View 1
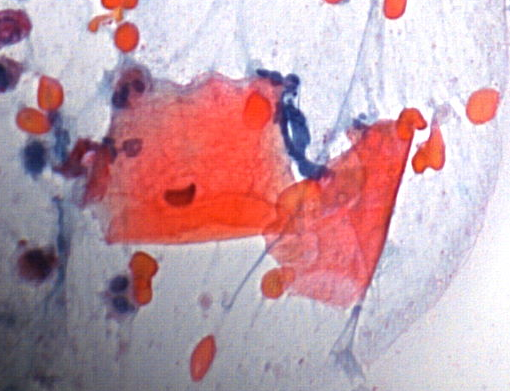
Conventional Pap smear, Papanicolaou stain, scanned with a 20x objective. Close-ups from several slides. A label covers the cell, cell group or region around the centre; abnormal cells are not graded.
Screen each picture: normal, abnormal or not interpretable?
Interpretation: negative for intraepithelial lesion or malignancy (NILM).
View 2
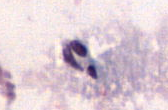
Read as not suitable for evaluation.
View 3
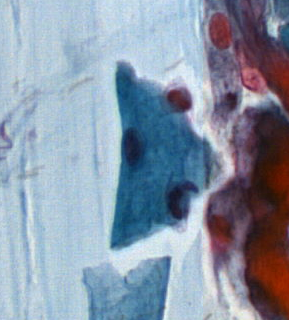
Classified as negative for intraepithelial lesion or malignancy (NILM).
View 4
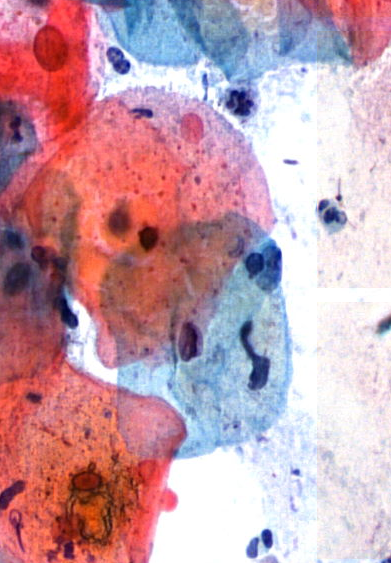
Classified as negative for intraepithelial lesion or malignancy (NILM).
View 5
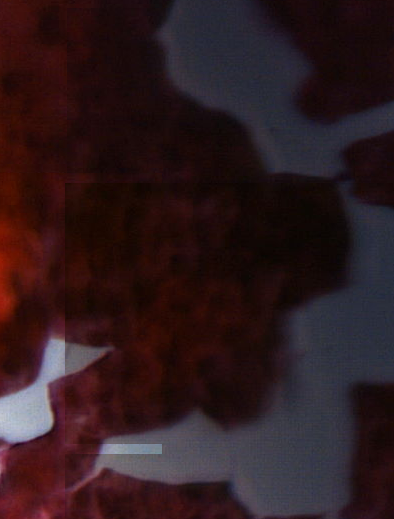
Not suitable for evaluation.